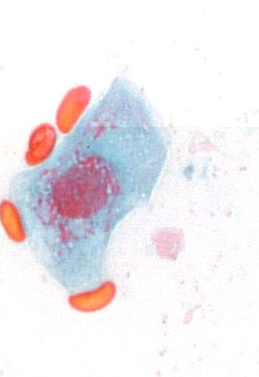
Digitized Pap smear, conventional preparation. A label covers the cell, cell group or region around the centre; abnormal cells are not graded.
{"screening_result": "abnormal cells (epithelial cell abnormality)"}